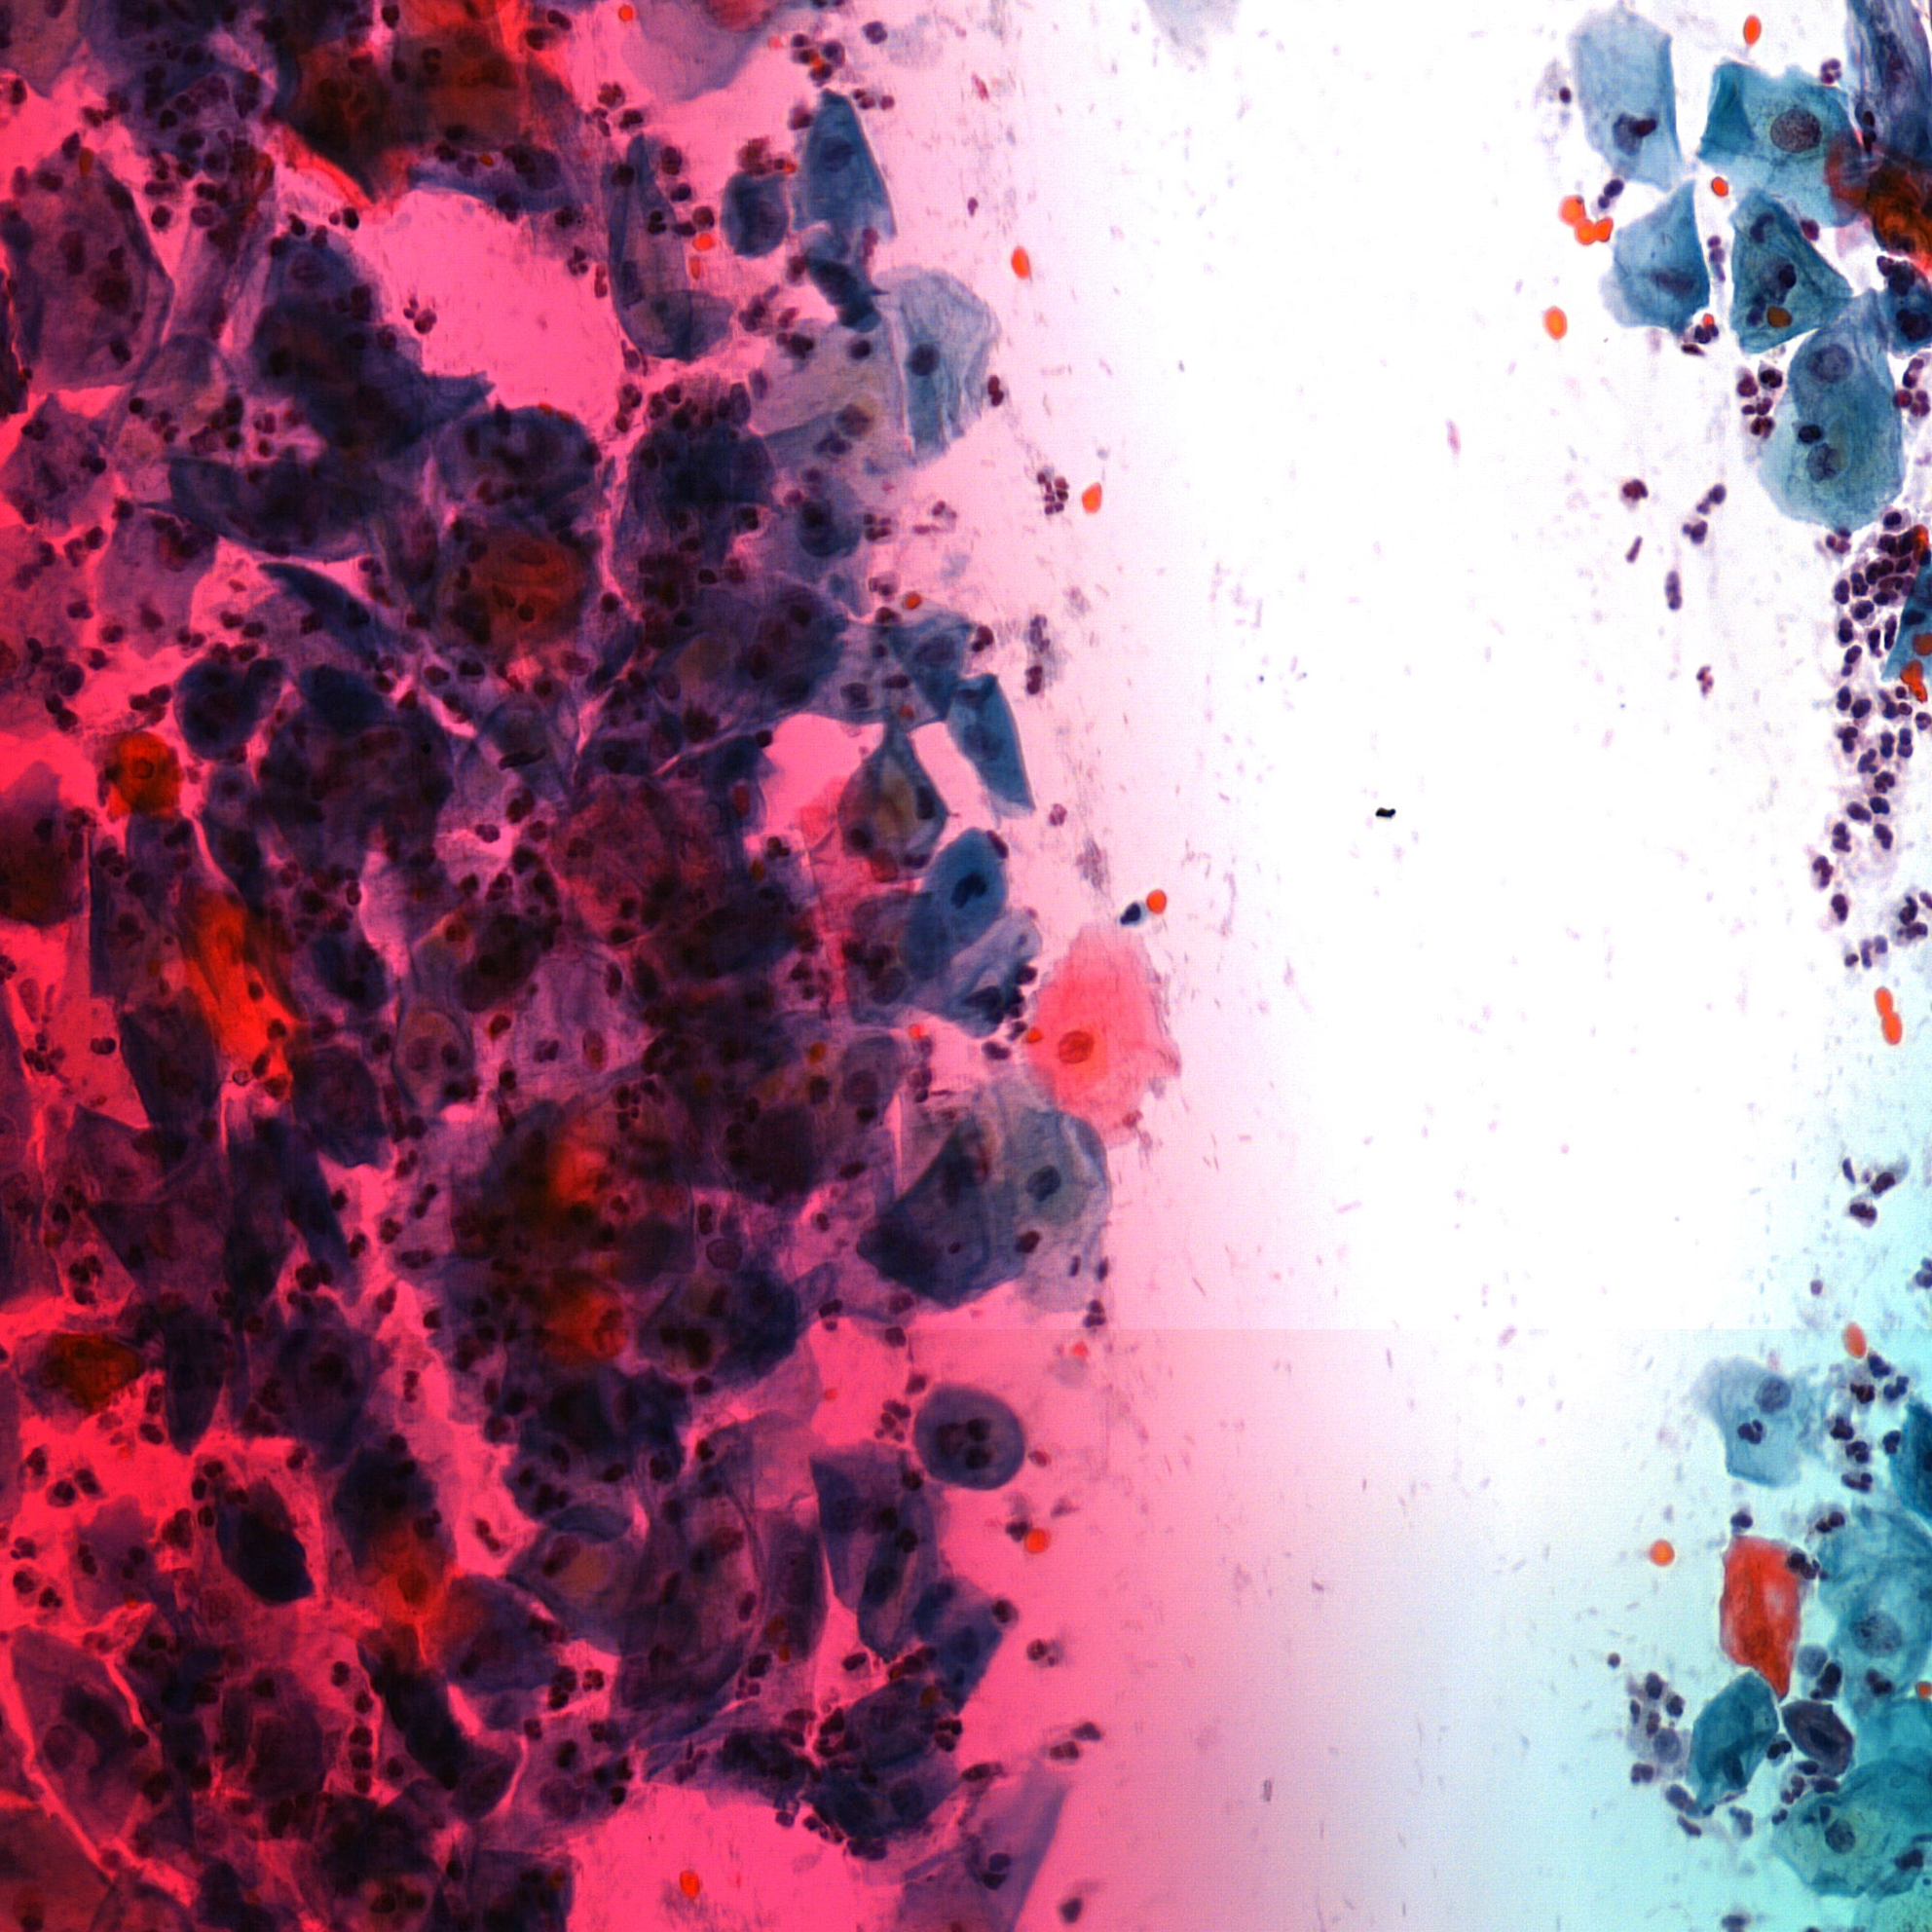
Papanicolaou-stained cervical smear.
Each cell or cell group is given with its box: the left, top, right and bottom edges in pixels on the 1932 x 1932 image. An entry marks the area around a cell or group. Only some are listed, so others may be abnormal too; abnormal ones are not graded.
- left=1516, top=113, right=1802, bottom=419: abnormal cells (epithelial cell abnormality)
- left=1733, top=1393, right=1932, bottom=1789: abnormal cells (epithelial cell abnormality)
- left=1656, top=1654, right=1931, bottom=1932: normal, NILM